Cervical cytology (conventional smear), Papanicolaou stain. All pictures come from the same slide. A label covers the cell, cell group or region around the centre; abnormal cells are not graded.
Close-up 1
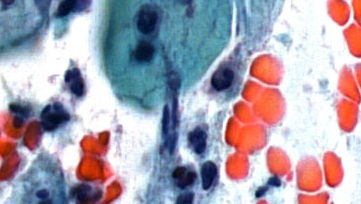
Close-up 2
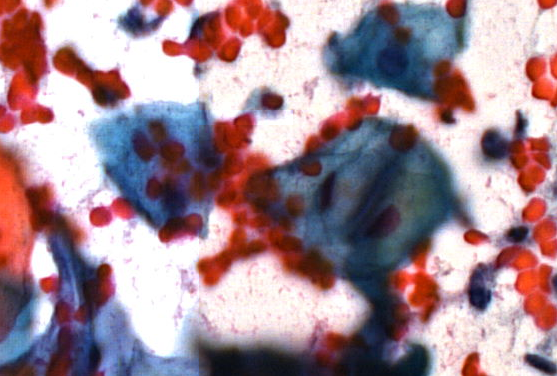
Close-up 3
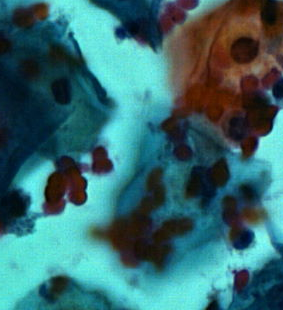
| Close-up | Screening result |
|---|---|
| 1 | no epithelial abnormality (NILM) |
| 2 | no epithelial abnormality (NILM) |
| 3 | no epithelial abnormality (NILM) |